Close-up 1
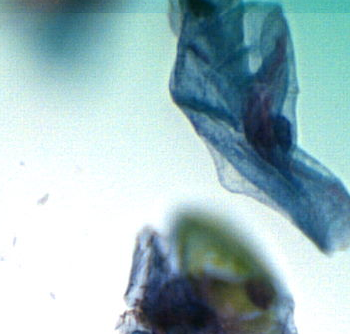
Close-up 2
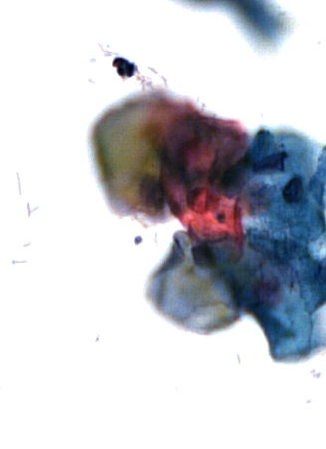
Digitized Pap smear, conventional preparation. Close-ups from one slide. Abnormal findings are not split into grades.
Close-up 1: not interpretable
Close-up 2: not interpretable